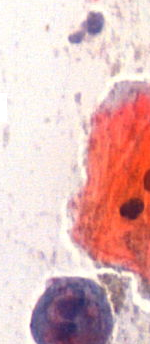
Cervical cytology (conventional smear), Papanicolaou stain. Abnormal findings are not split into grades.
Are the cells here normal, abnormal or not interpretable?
Interpretation: no epithelial abnormality (NILM).